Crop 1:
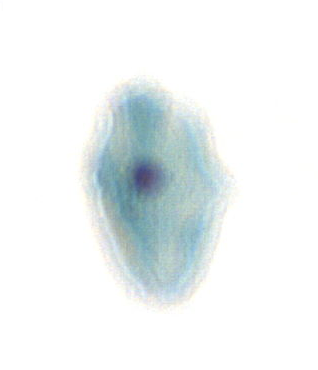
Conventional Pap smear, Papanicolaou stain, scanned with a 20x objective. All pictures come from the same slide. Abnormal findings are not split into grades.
Classified as not suitable for evaluation.
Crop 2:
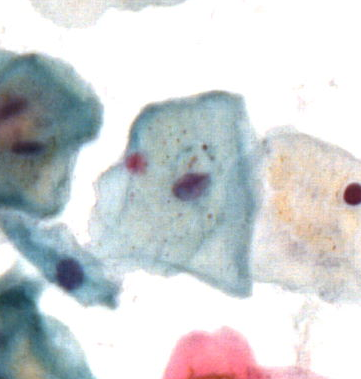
Interpretation: no epithelial abnormality (NILM).
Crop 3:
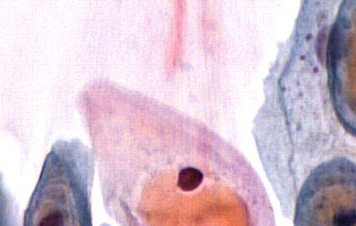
Interpretation: not suitable for evaluation.
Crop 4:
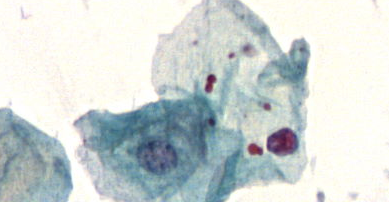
Read as no epithelial abnormality (NILM).
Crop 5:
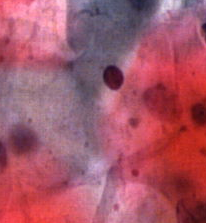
Classified as not suitable for evaluation.